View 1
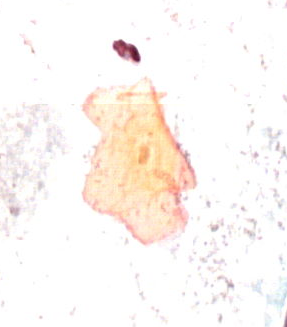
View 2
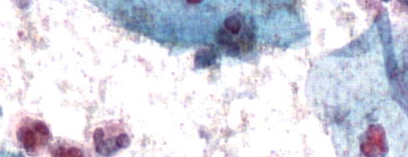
Papanicolaou-stained cervical smear.
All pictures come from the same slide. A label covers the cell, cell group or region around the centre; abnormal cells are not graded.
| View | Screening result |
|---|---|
| 1 | no epithelial abnormality (NILM) |
| 2 | not interpretable |